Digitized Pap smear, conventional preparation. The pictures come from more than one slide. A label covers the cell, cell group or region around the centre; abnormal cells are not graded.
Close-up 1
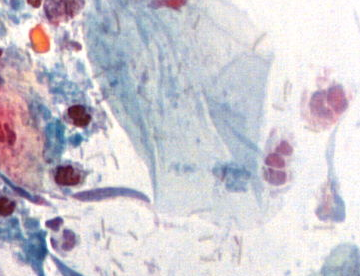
Classified as not suitable for evaluation.
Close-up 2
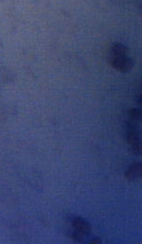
Read as not suitable for evaluation.
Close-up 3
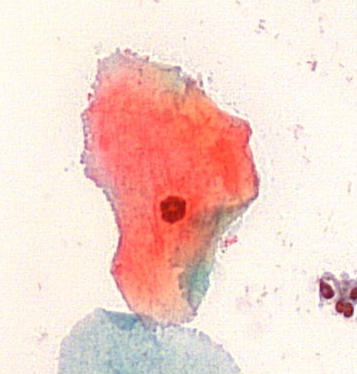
Interpretation: no epithelial abnormality (NILM).
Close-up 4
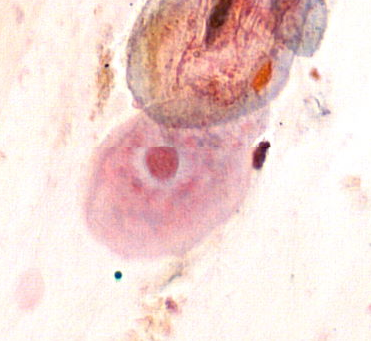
Classified as no epithelial abnormality (NILM).
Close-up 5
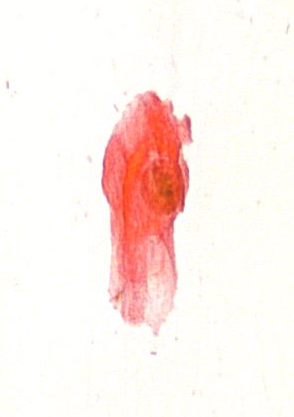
Seen here: not suitable for evaluation.
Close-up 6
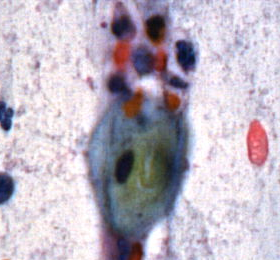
Read as no epithelial abnormality (NILM).